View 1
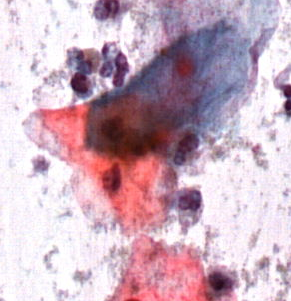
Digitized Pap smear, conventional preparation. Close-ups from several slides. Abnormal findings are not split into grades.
Screening result: normal cells (NILM)
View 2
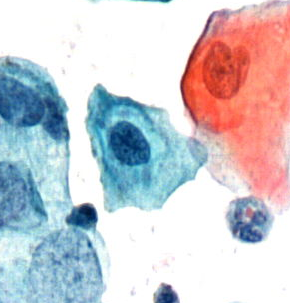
Screening result: epithelial cell abnormality
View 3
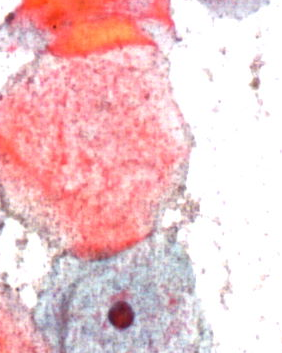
Screening result: not suitable for evaluation
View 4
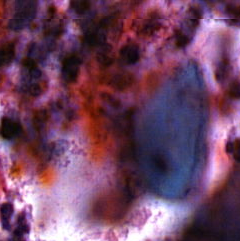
Screening result: not suitable for evaluation
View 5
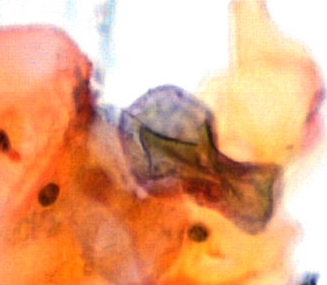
Screening result: normal cells (NILM)
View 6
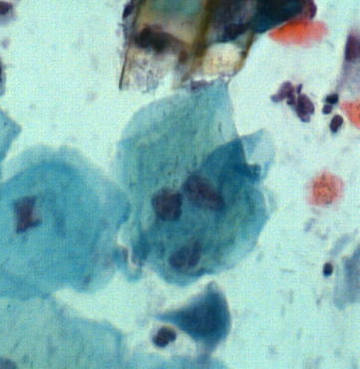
Screening result: normal cells (NILM)
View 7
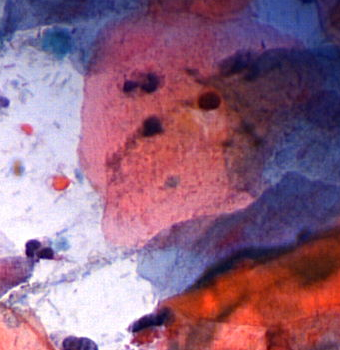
Screening result: normal cells (NILM)
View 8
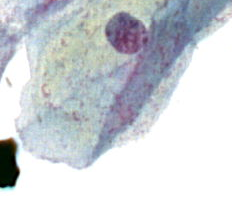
Screening result: not suitable for evaluation